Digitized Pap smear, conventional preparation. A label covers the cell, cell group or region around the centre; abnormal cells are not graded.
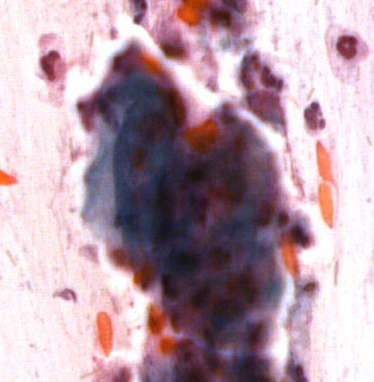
{"screening_result": "not interpretable"}